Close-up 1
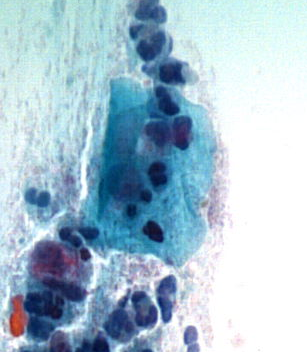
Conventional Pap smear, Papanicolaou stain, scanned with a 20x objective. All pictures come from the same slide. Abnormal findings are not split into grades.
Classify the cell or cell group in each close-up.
Read as normal, NILM.
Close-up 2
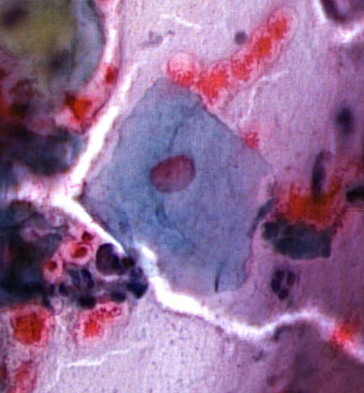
Read as normal, NILM.
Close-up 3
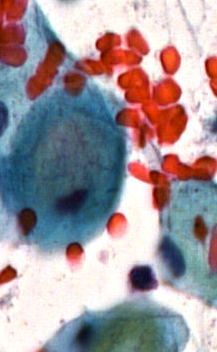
Interpretation: normal, NILM.
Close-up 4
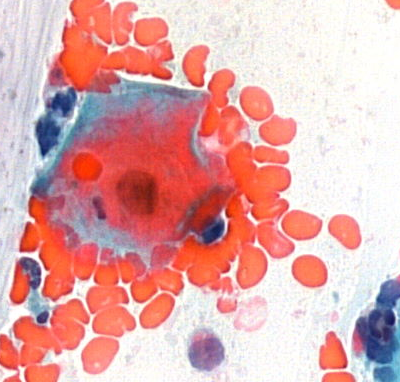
Interpretation: epithelial cell abnormality.
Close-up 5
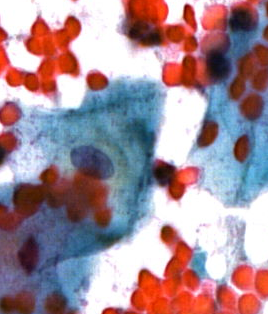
Read as normal, NILM.